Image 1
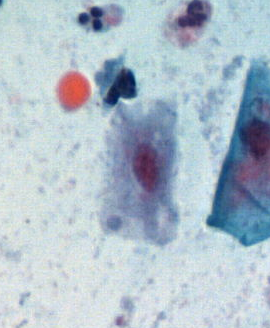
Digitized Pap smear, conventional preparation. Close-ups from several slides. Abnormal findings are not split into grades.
Interpretation: normal, NILM.
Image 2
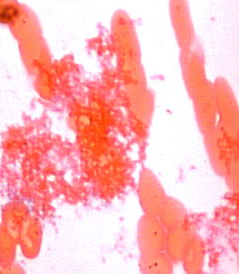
Classified as unsuitable for assessment.